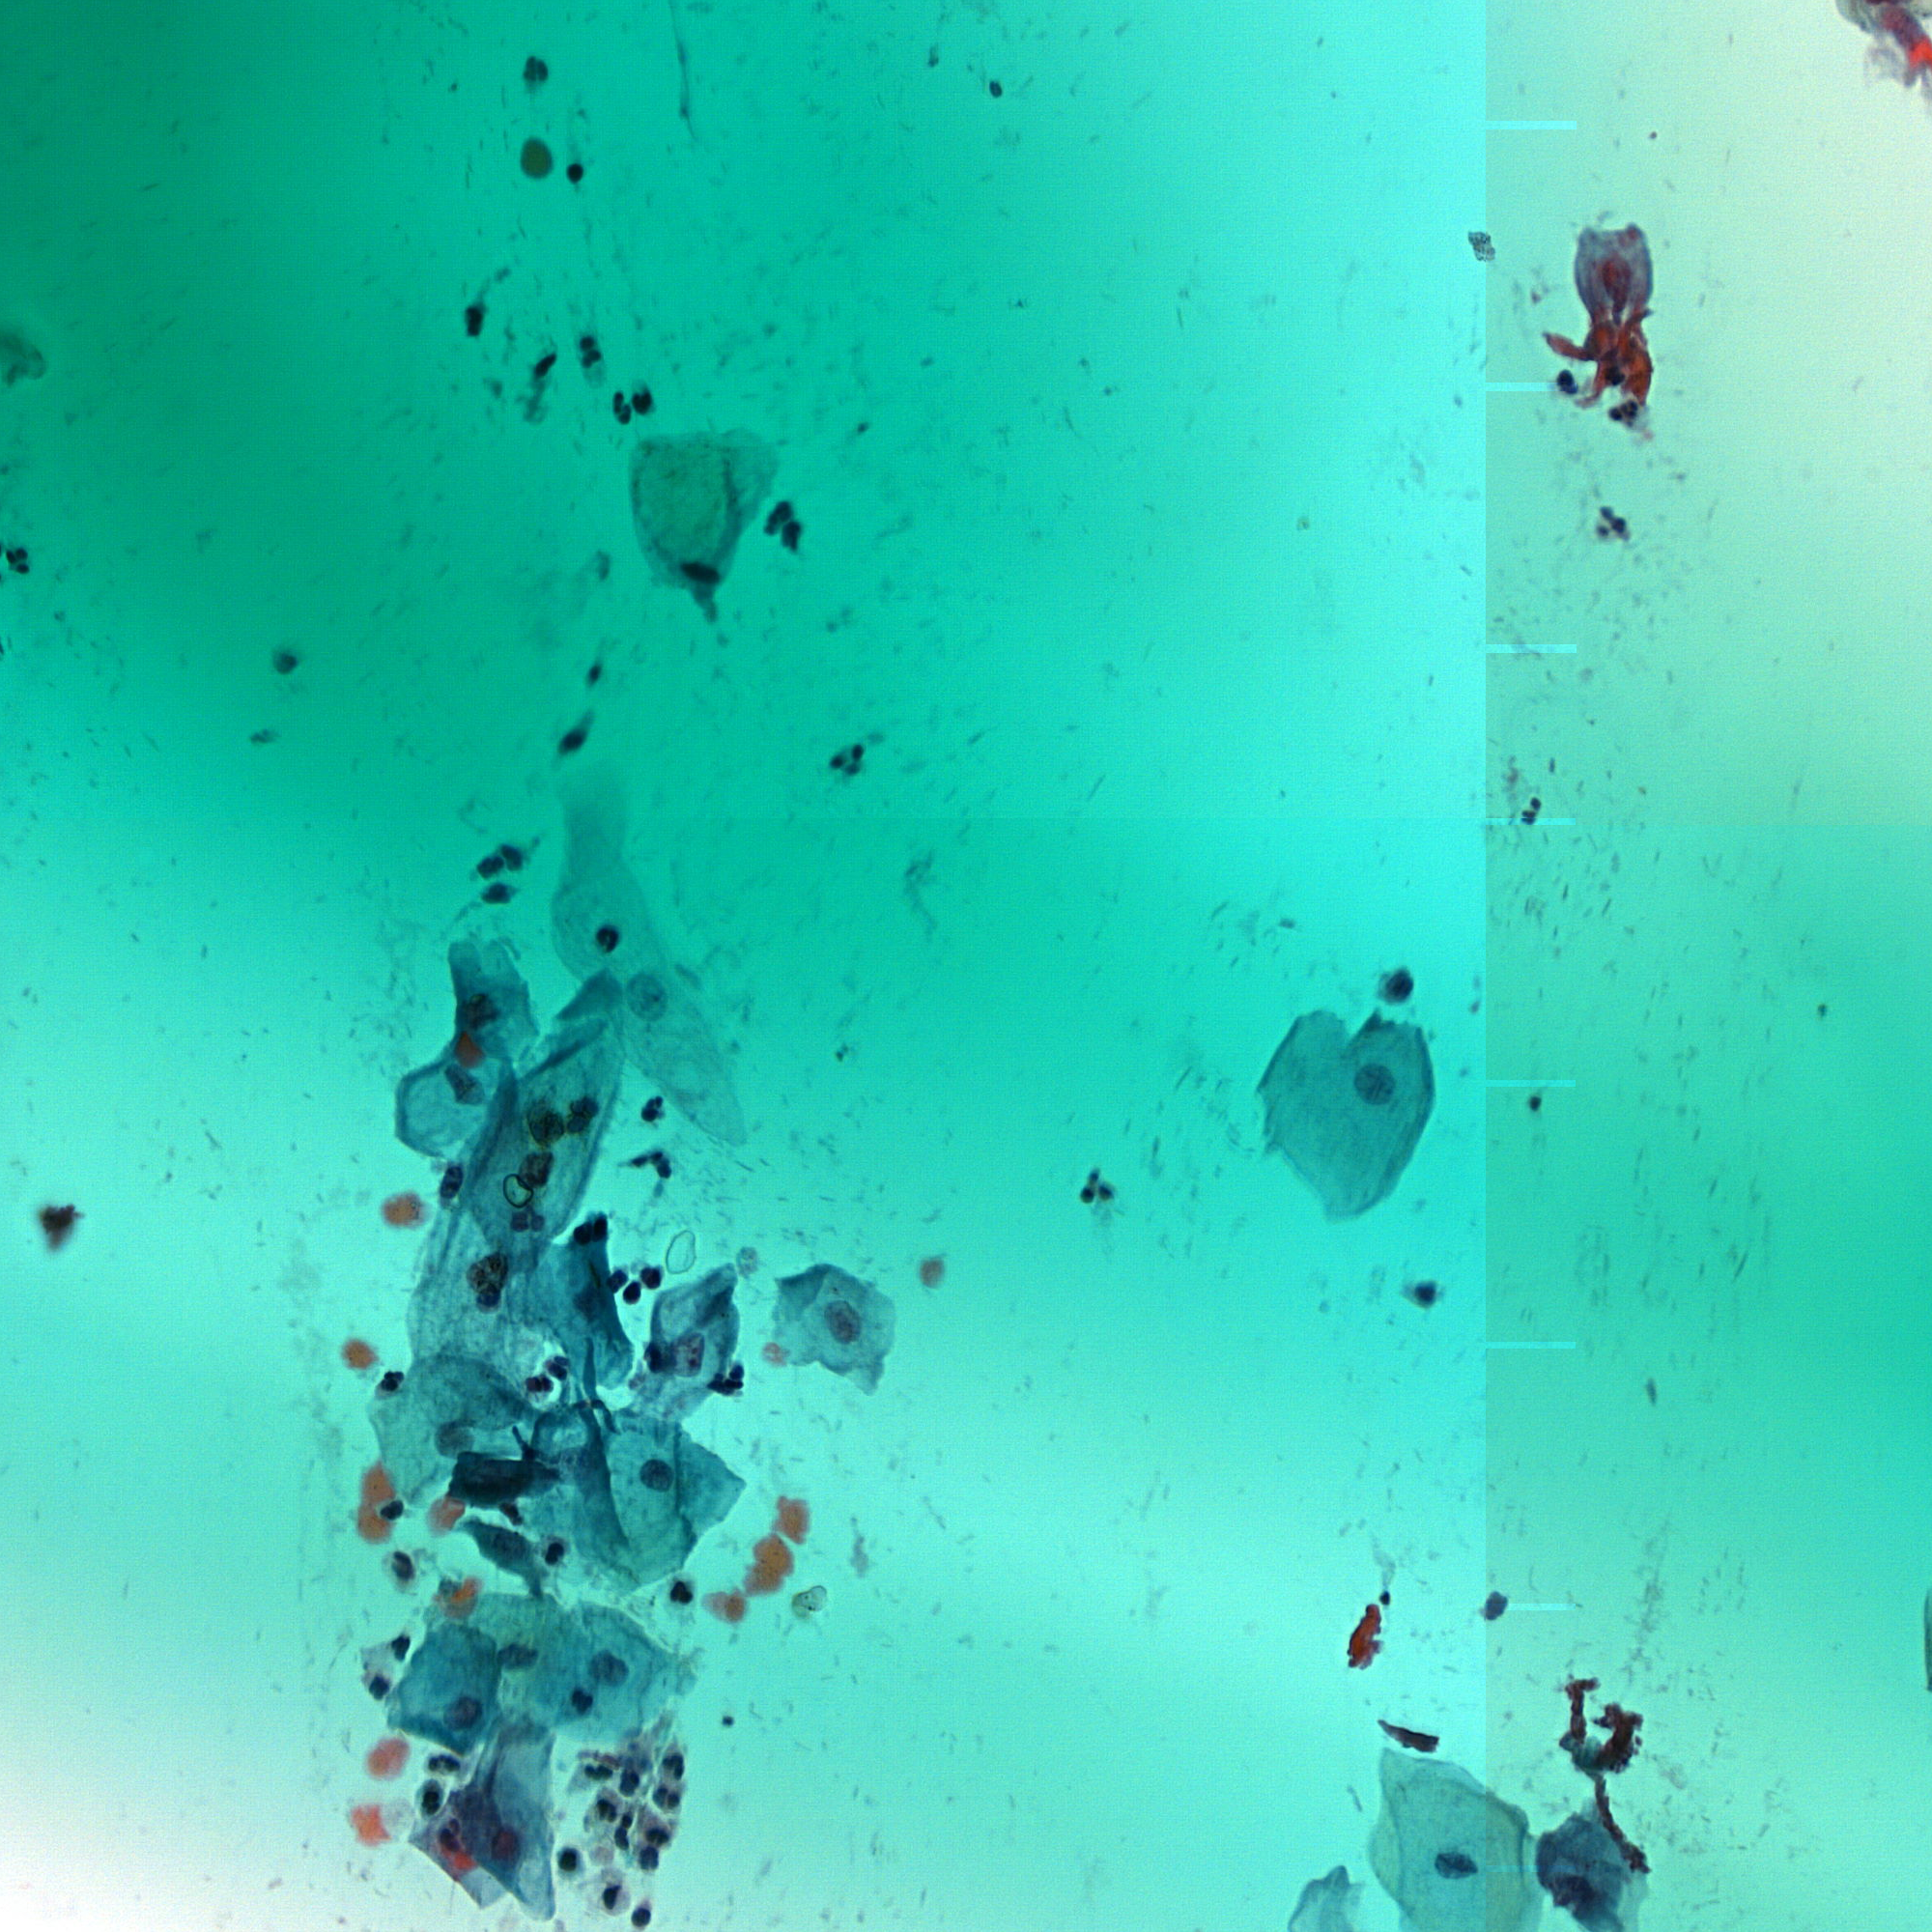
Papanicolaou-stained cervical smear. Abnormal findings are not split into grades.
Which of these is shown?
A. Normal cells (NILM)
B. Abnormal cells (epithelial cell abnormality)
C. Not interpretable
A. Normal cells (NILM)